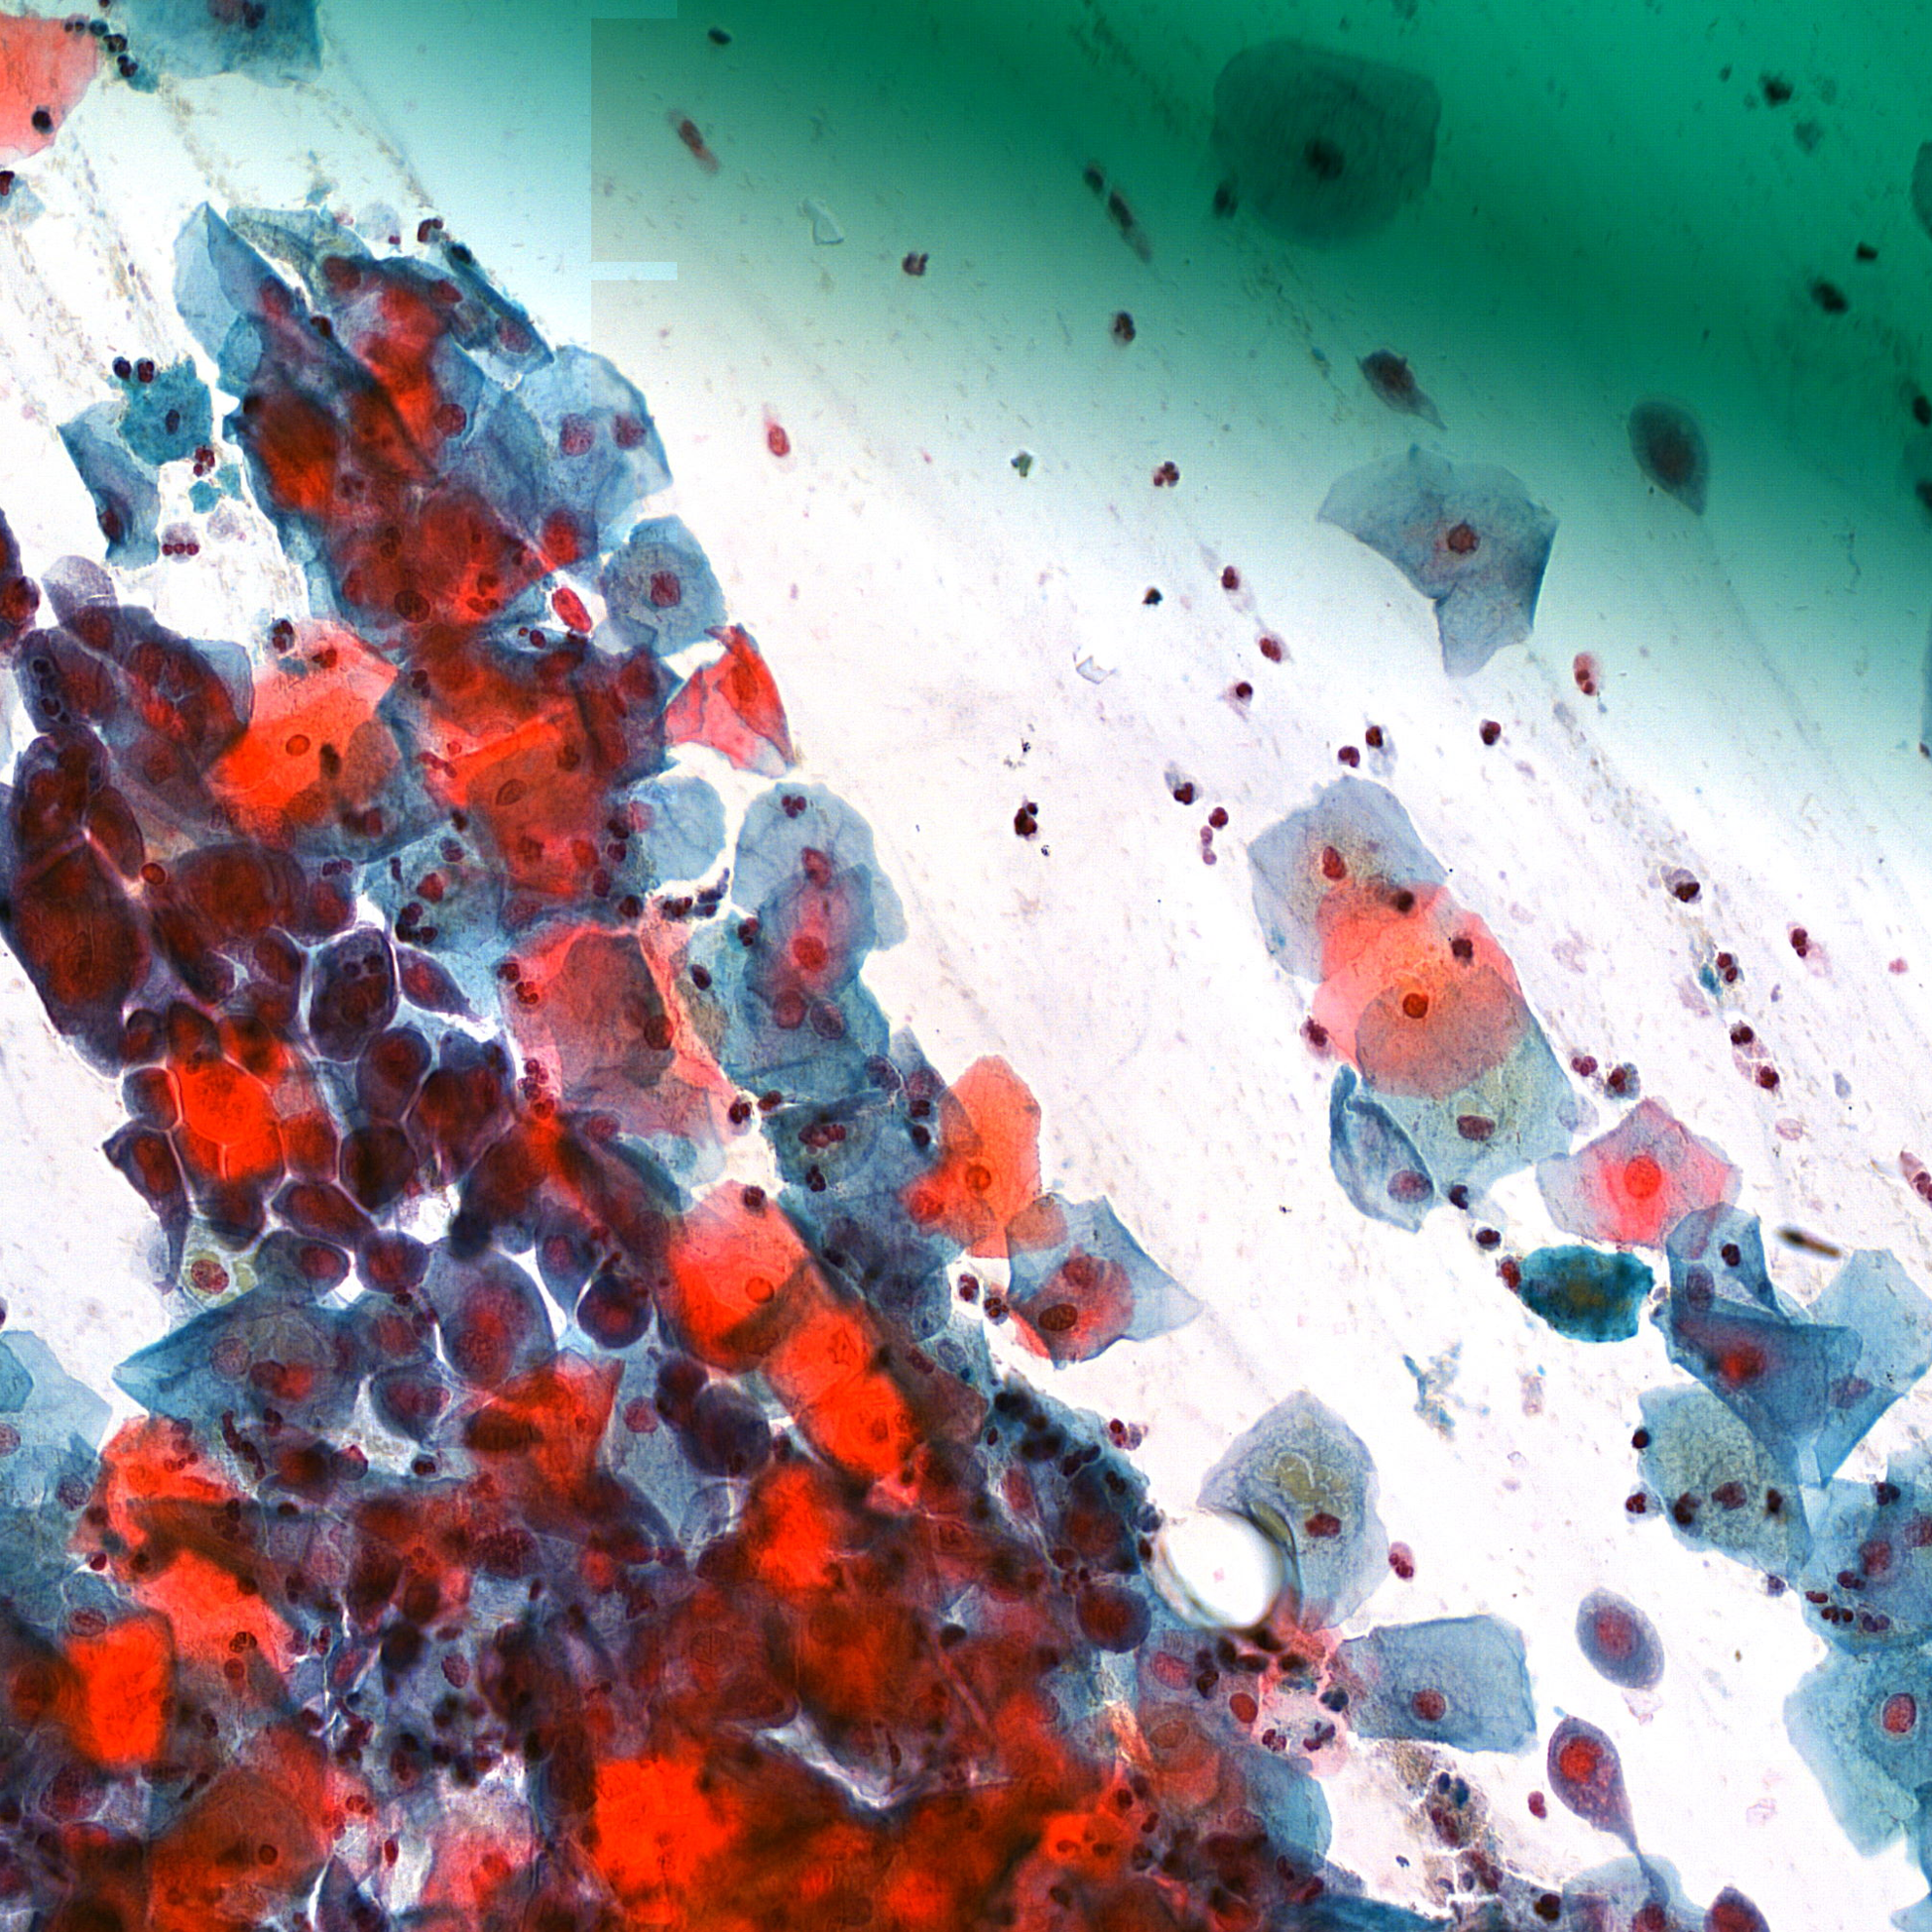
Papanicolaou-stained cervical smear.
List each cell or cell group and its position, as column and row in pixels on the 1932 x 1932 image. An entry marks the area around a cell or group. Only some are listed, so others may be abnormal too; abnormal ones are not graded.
No epithelial abnormality (NILM) at column 336, row 295
No epithelial abnormality (NILM) at column 131, row 435
No epithelial abnormality (NILM) at column 817, row 869
No epithelial abnormality (NILM) at column 1581, row 1300